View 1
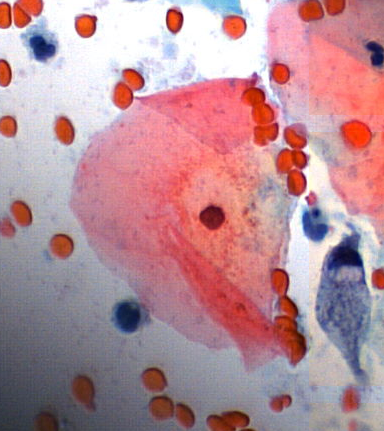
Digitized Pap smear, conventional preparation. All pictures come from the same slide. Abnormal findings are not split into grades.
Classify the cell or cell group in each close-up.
Seen here: normal cells (NILM).
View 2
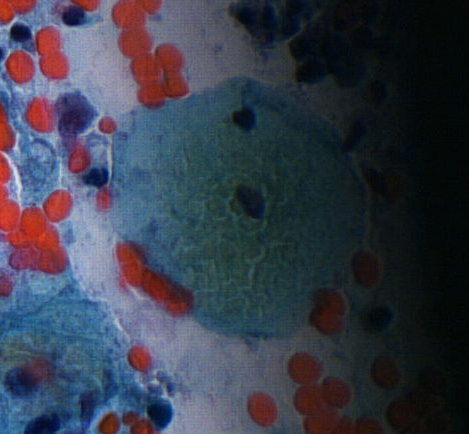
Seen here: normal cells (NILM).
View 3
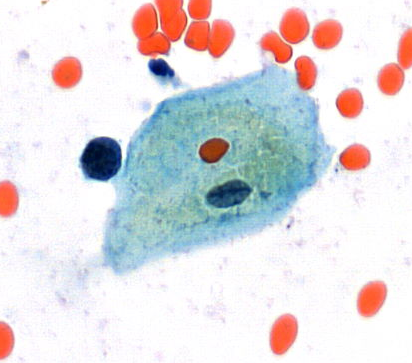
Normal cells (NILM).